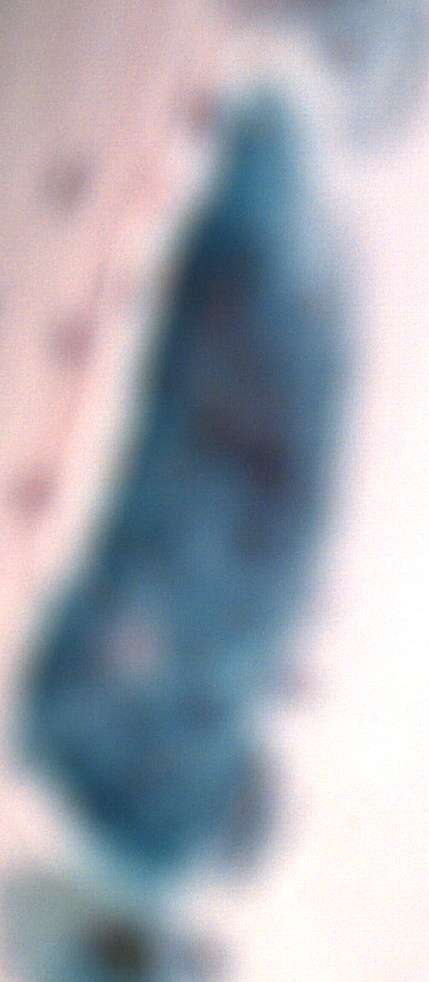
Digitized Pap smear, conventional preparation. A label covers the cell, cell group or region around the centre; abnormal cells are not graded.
Read as not suitable for evaluation.